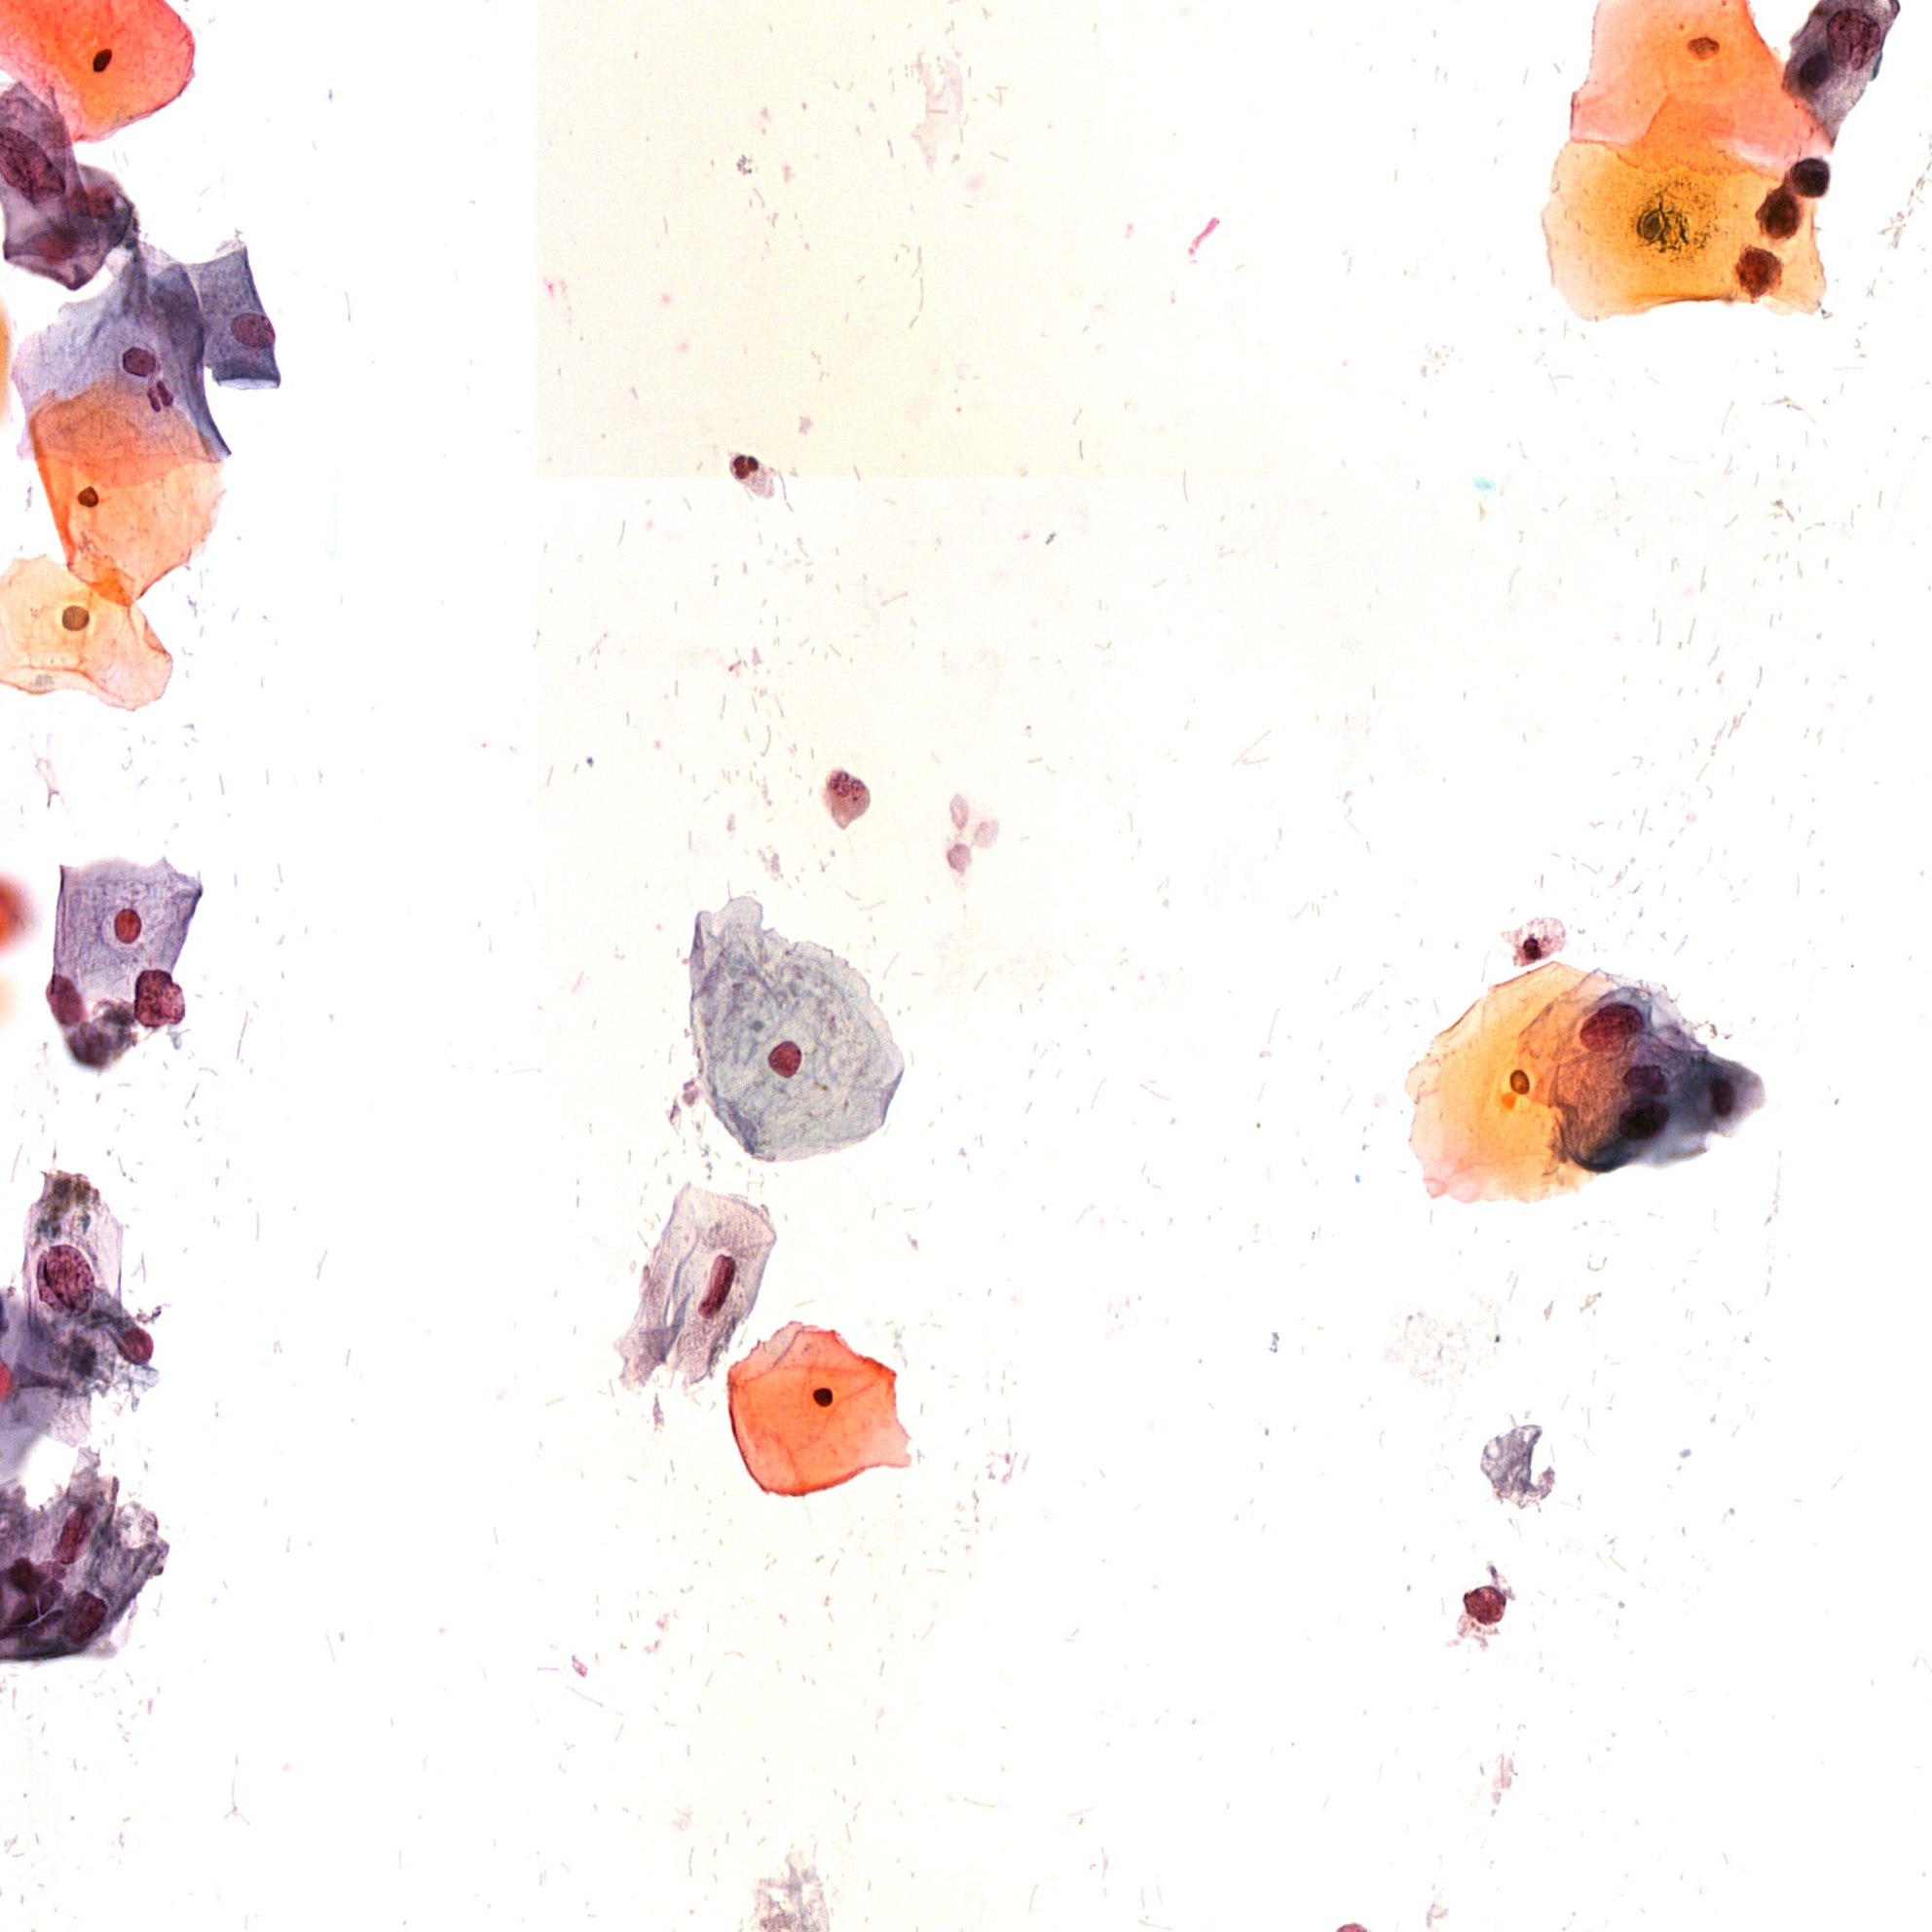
Papanicolaou-stained cervical smear.
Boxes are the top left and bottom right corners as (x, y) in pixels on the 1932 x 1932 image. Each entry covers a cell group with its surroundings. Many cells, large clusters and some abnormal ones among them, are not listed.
1. No epithelial abnormality (NILM): (0, 773), (289, 1155)
2. Epithelial cell abnormality: (0, 1161), (223, 1567)
3. Epithelial cell abnormality: (0, 1408), (243, 1747)